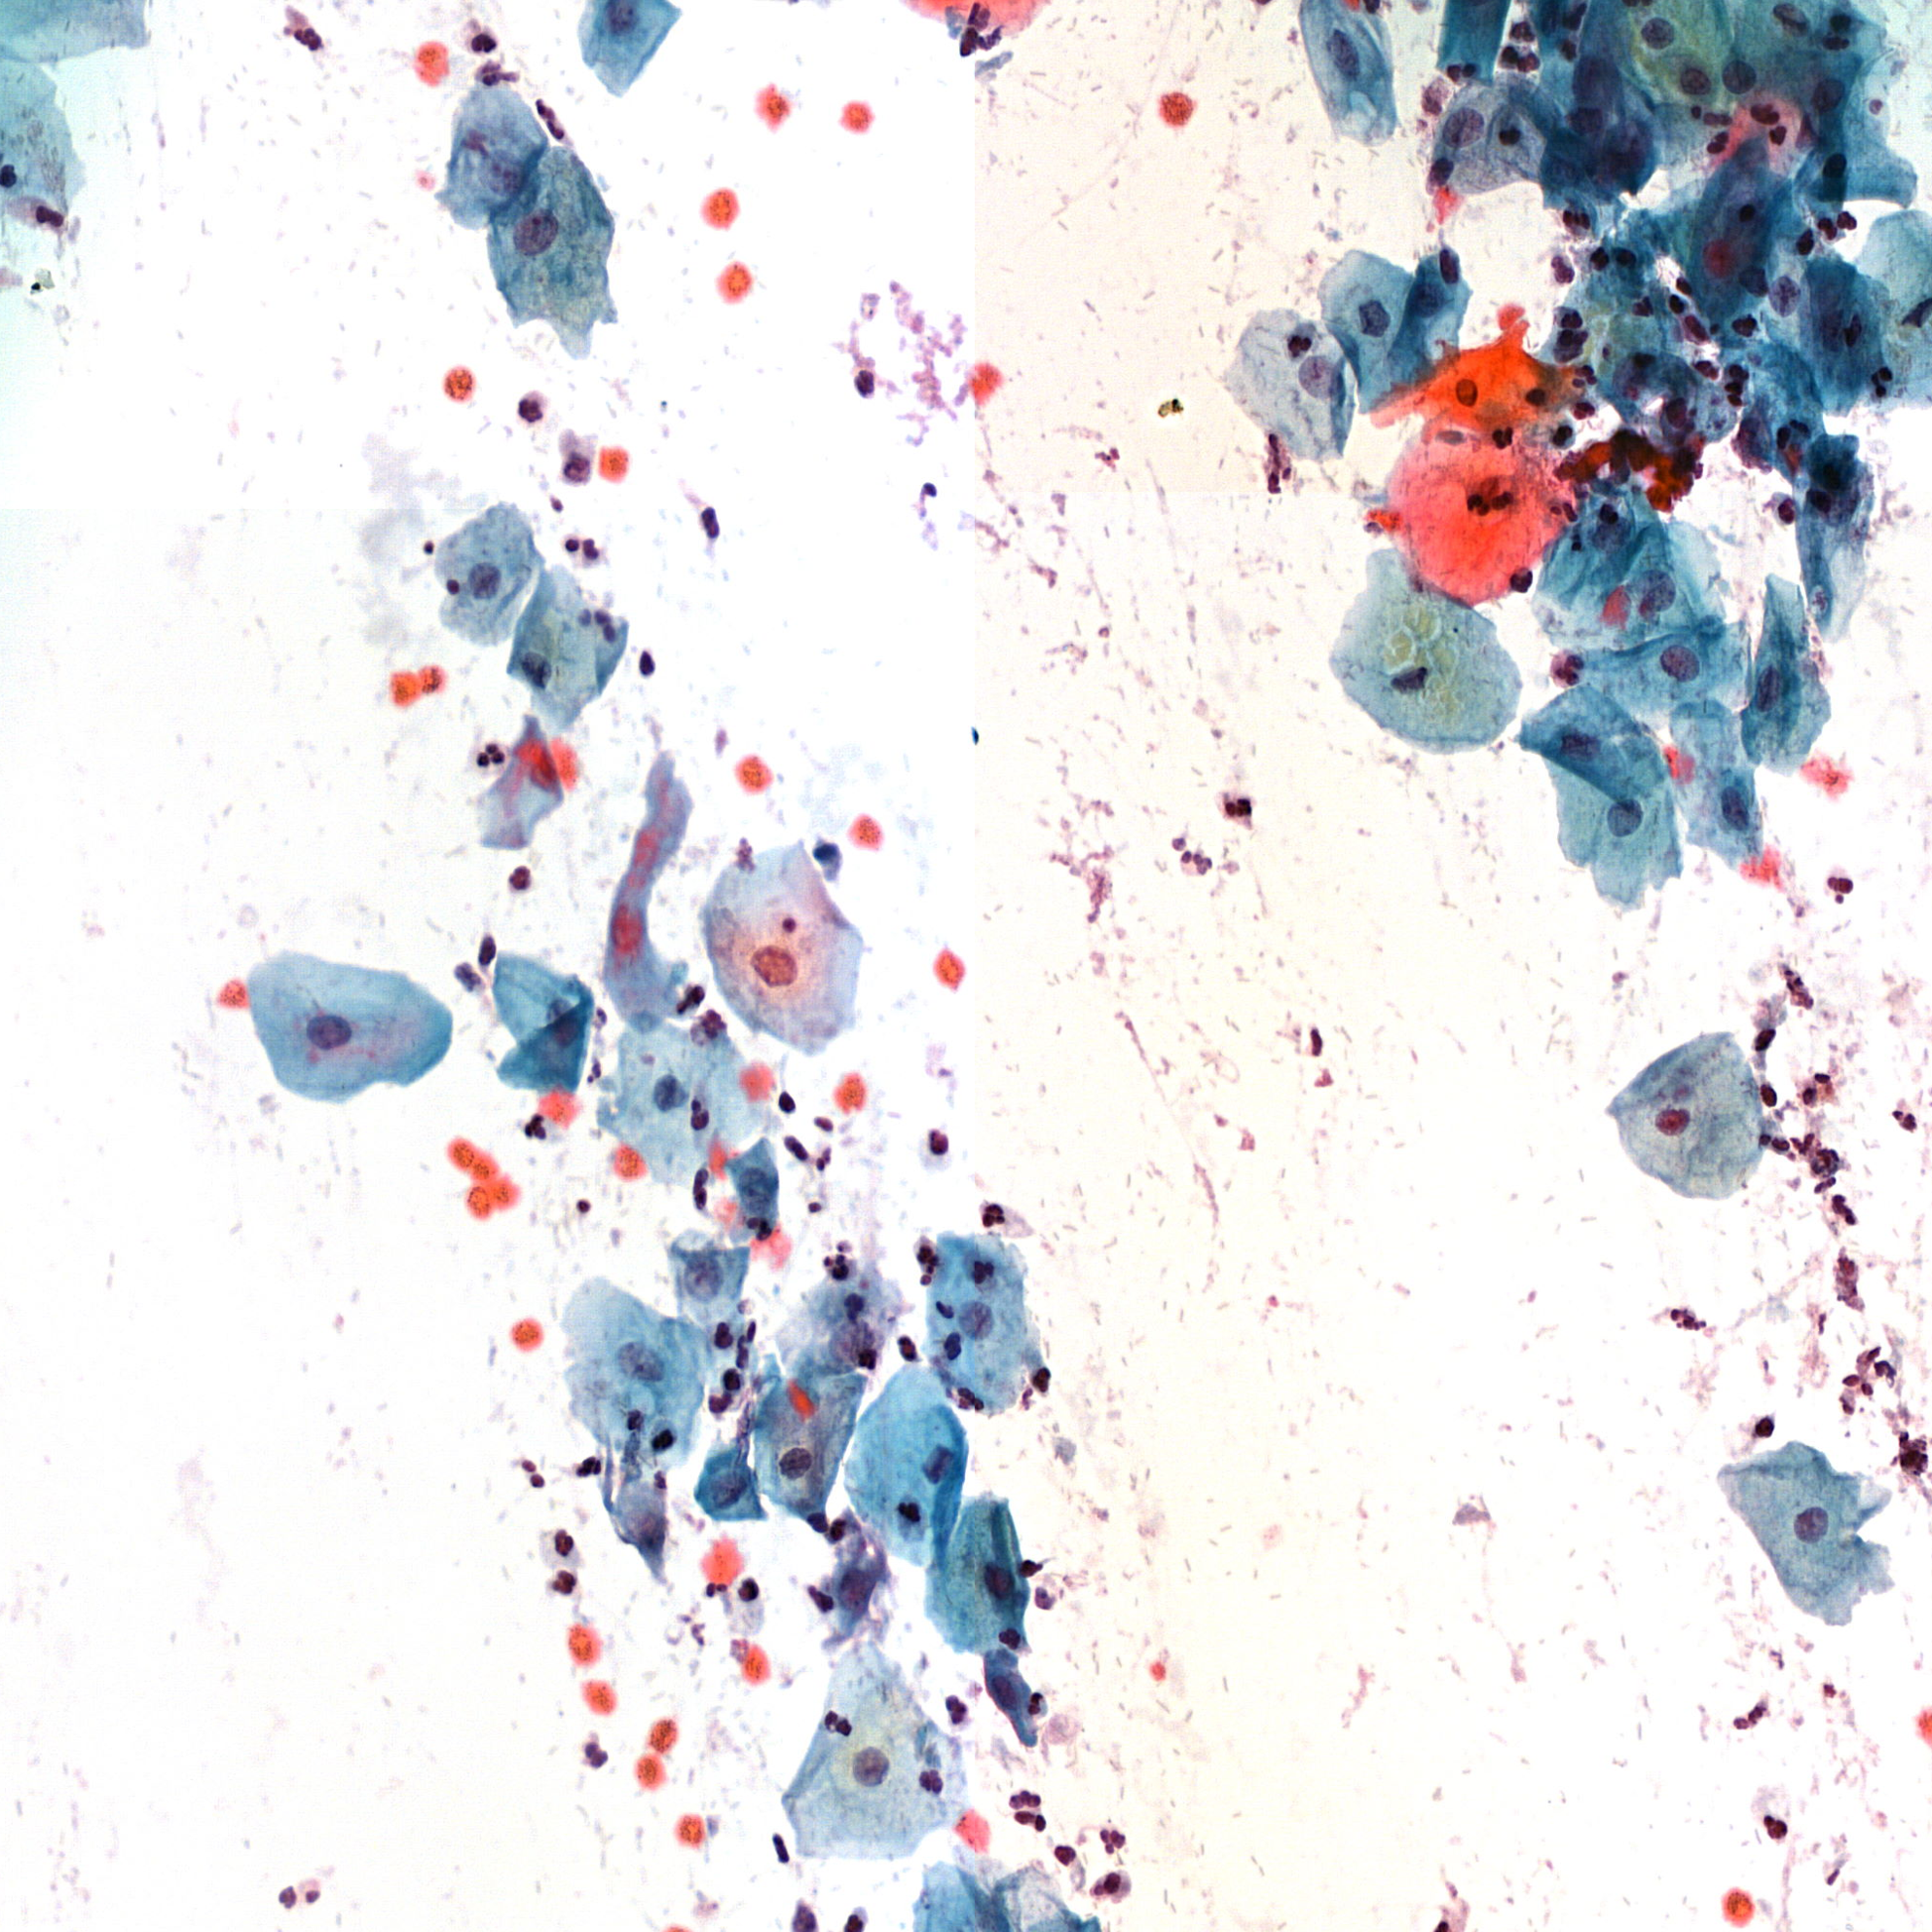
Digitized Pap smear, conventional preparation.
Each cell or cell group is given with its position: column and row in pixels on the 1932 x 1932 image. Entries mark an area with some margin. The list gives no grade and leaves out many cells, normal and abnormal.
Normal, NILM at column 1346, row 64
Normal, NILM at column 530, row 215
Epithelial cell abnormality at column 1855, row 314
Normal, NILM at column 1353, row 353
Normal, NILM at column 532, row 616
Normal, NILM at column 1424, row 649
Epithelial cell abnormality at column 1680, row 686
Normal, NILM at column 781, row 949
Normal, NILM at column 546, row 1024
Normal, NILM at column 347, row 1027
Normal, NILM at column 686, row 1070
Normal, NILM at column 1693, row 1117
Normal, NILM at column 1801, row 1533
Normal, NILM at column 875, row 1751
Not interpretable at column 1003, row 1905